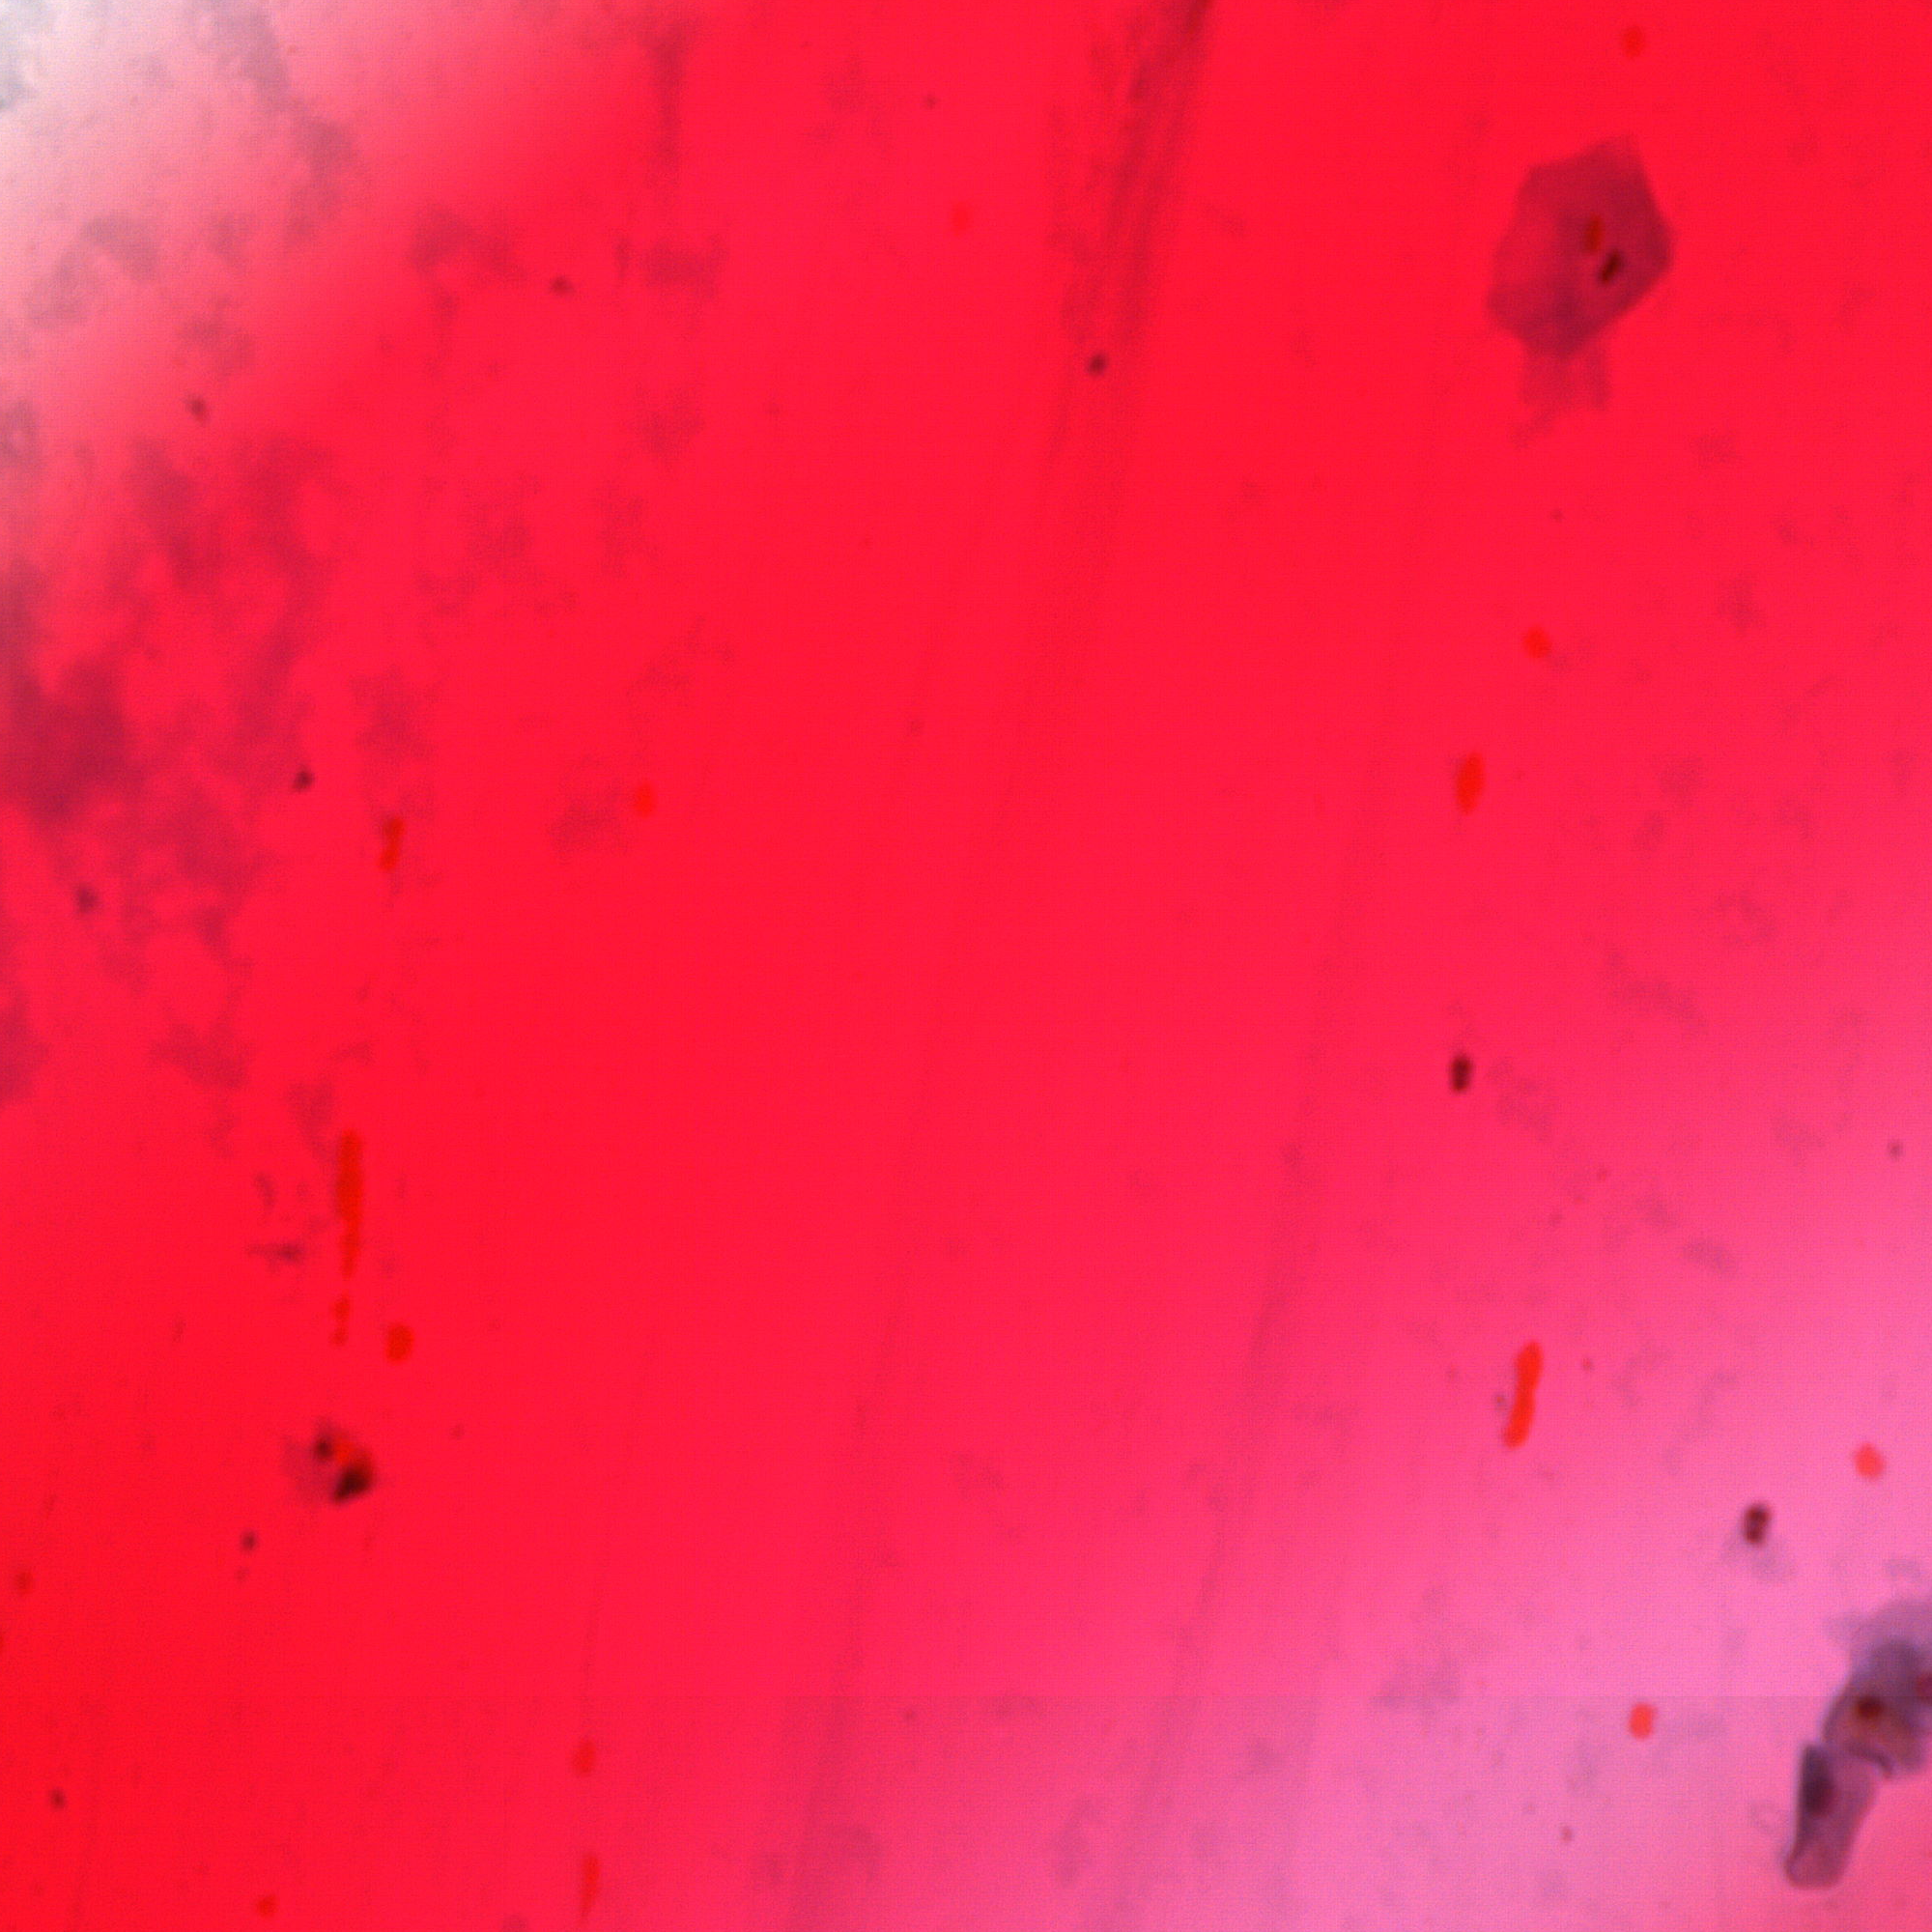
Digitized Pap smear, conventional preparation.
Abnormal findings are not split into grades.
{"screening_result": "not interpretable"}